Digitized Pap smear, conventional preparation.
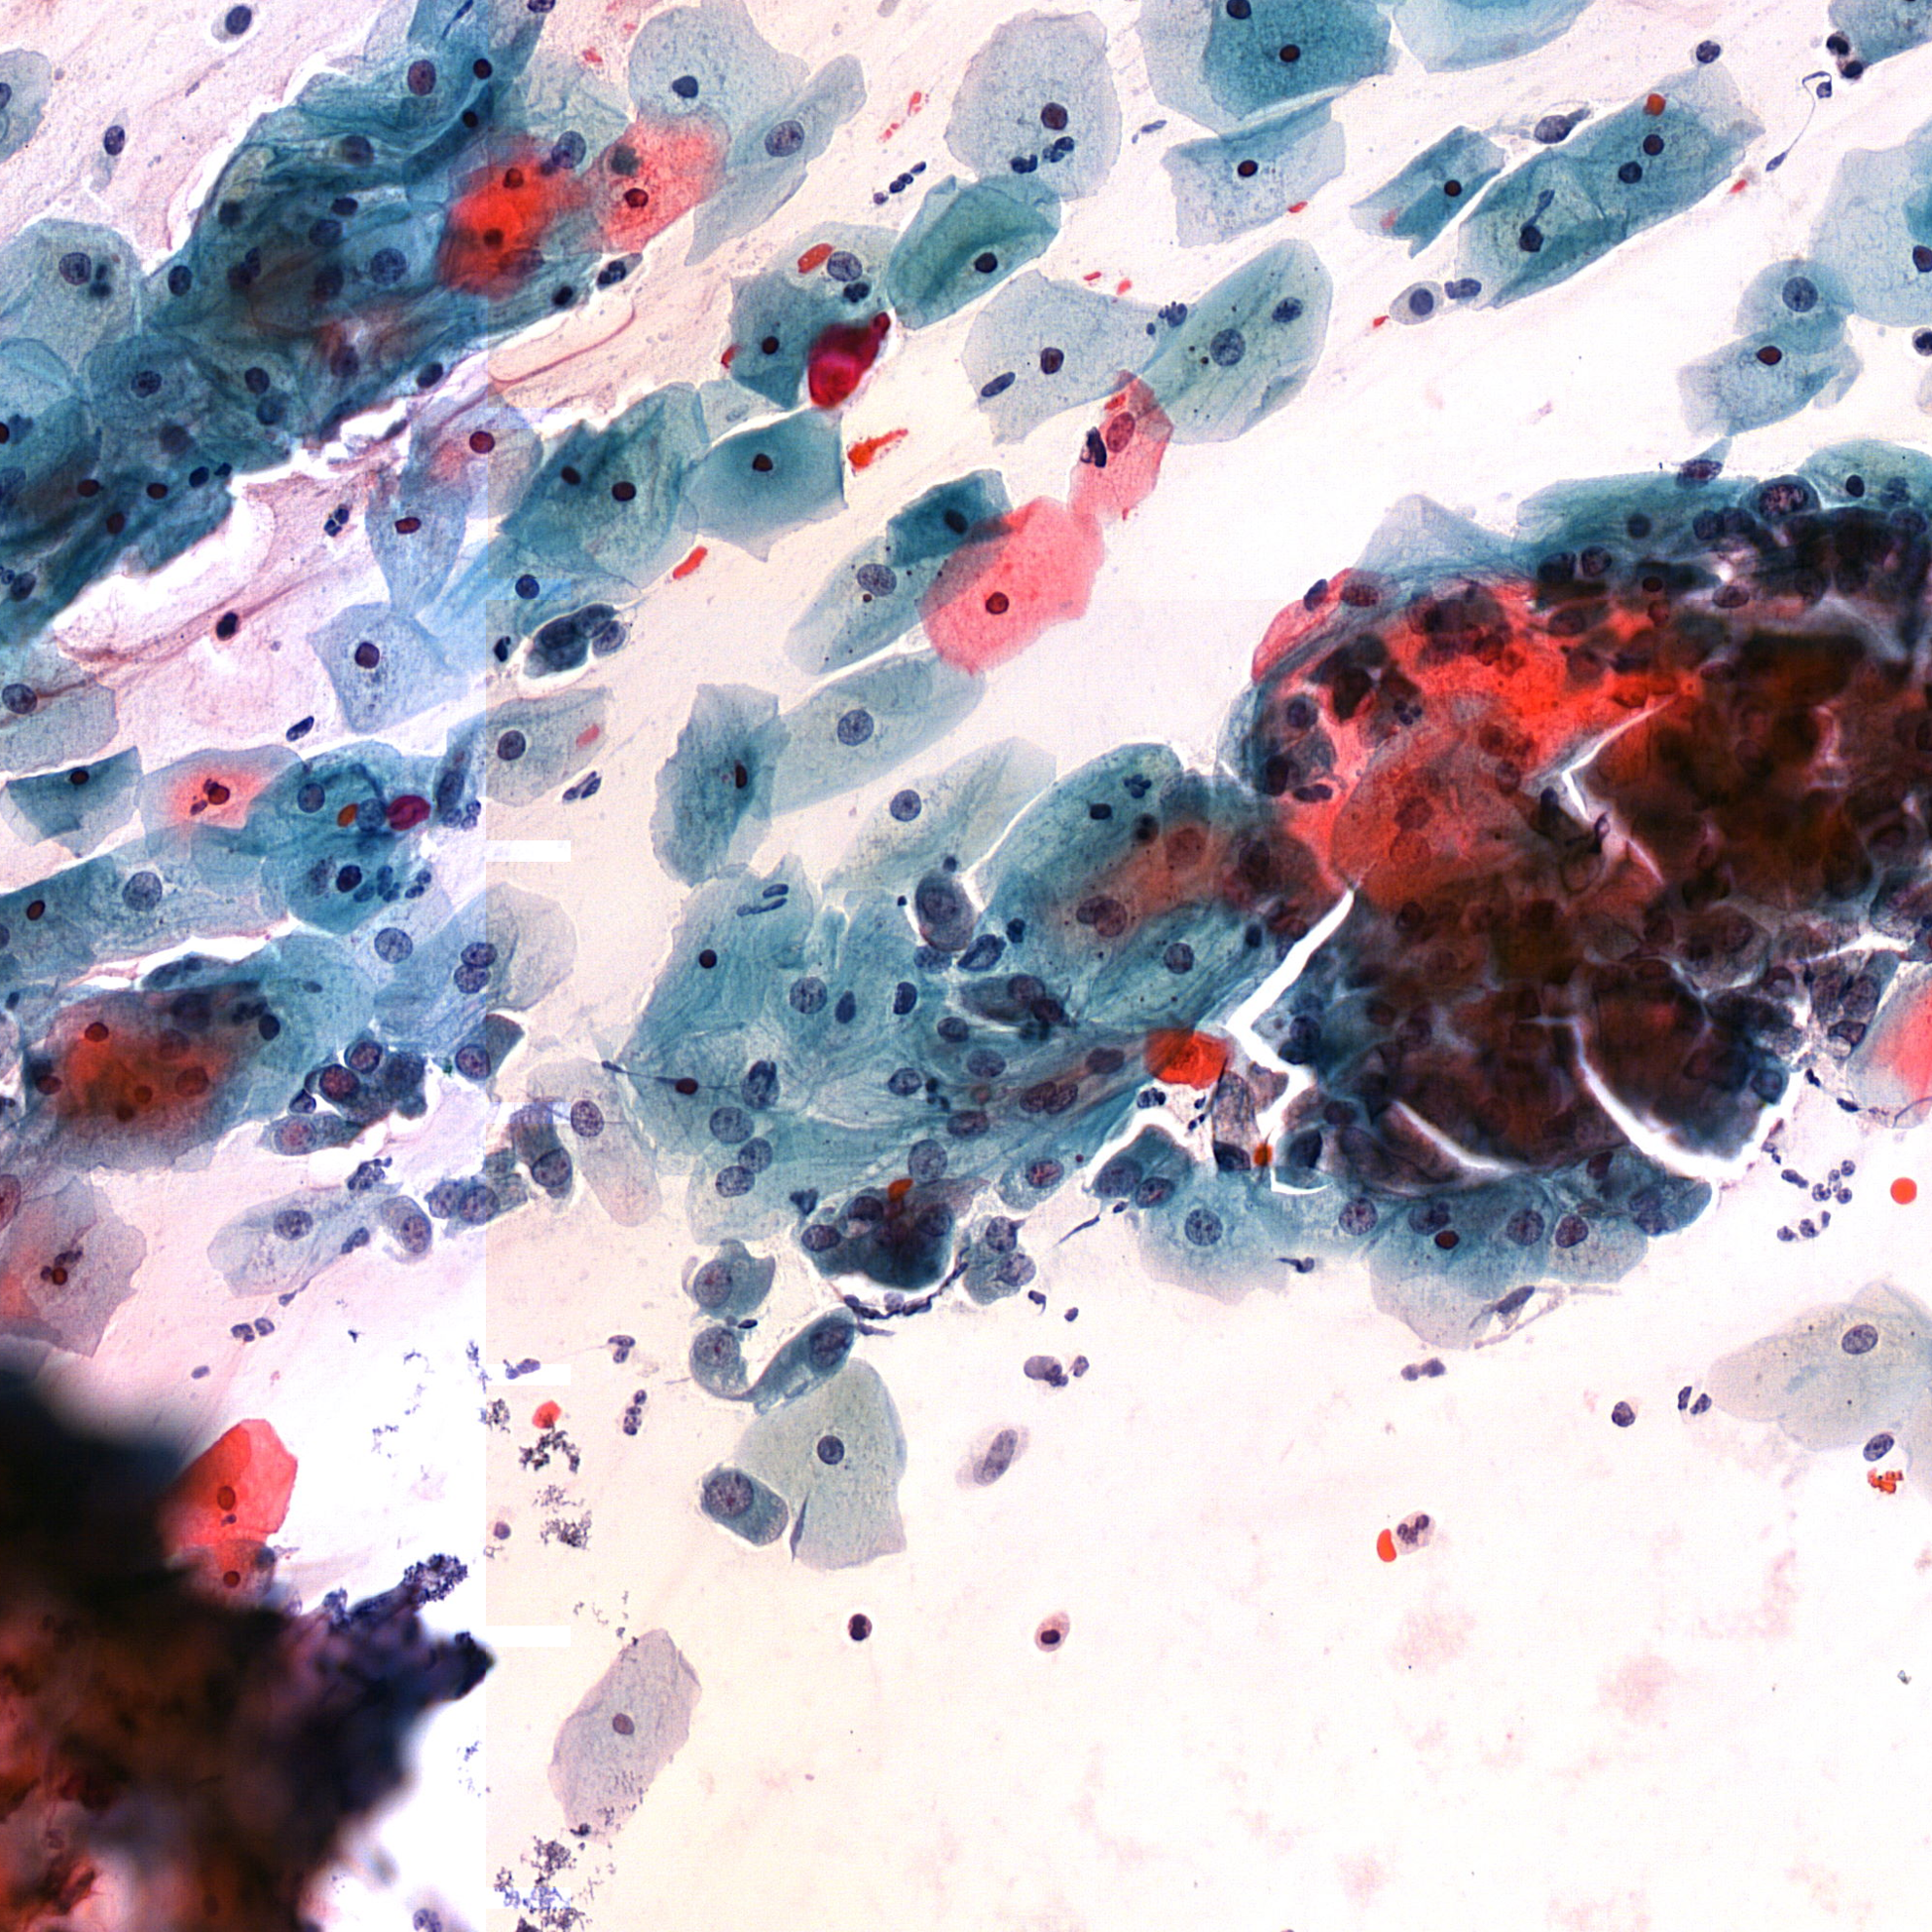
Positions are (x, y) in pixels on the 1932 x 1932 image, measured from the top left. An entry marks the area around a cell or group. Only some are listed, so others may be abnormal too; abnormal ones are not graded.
Abnormal epithelial cells: (1873, 511); (1133, 885); (1671, 1068); (169, 1088); (1634, 1197); (894, 1219)
Normal cells (NILM): (464, 31); (947, 250); (222, 1496)